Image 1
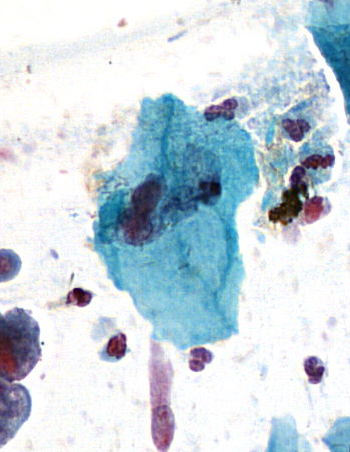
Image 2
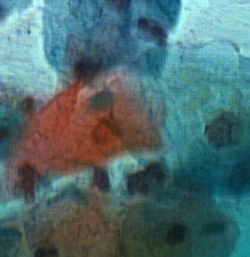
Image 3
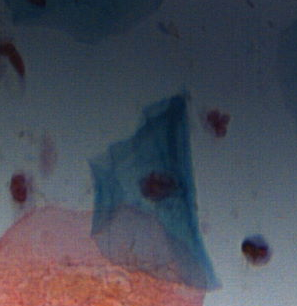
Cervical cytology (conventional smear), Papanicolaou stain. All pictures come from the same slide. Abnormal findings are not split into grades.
{"image_1": "normal cells (NILM)", "image_2": "normal cells (NILM)", "image_3": "normal cells (NILM)"}